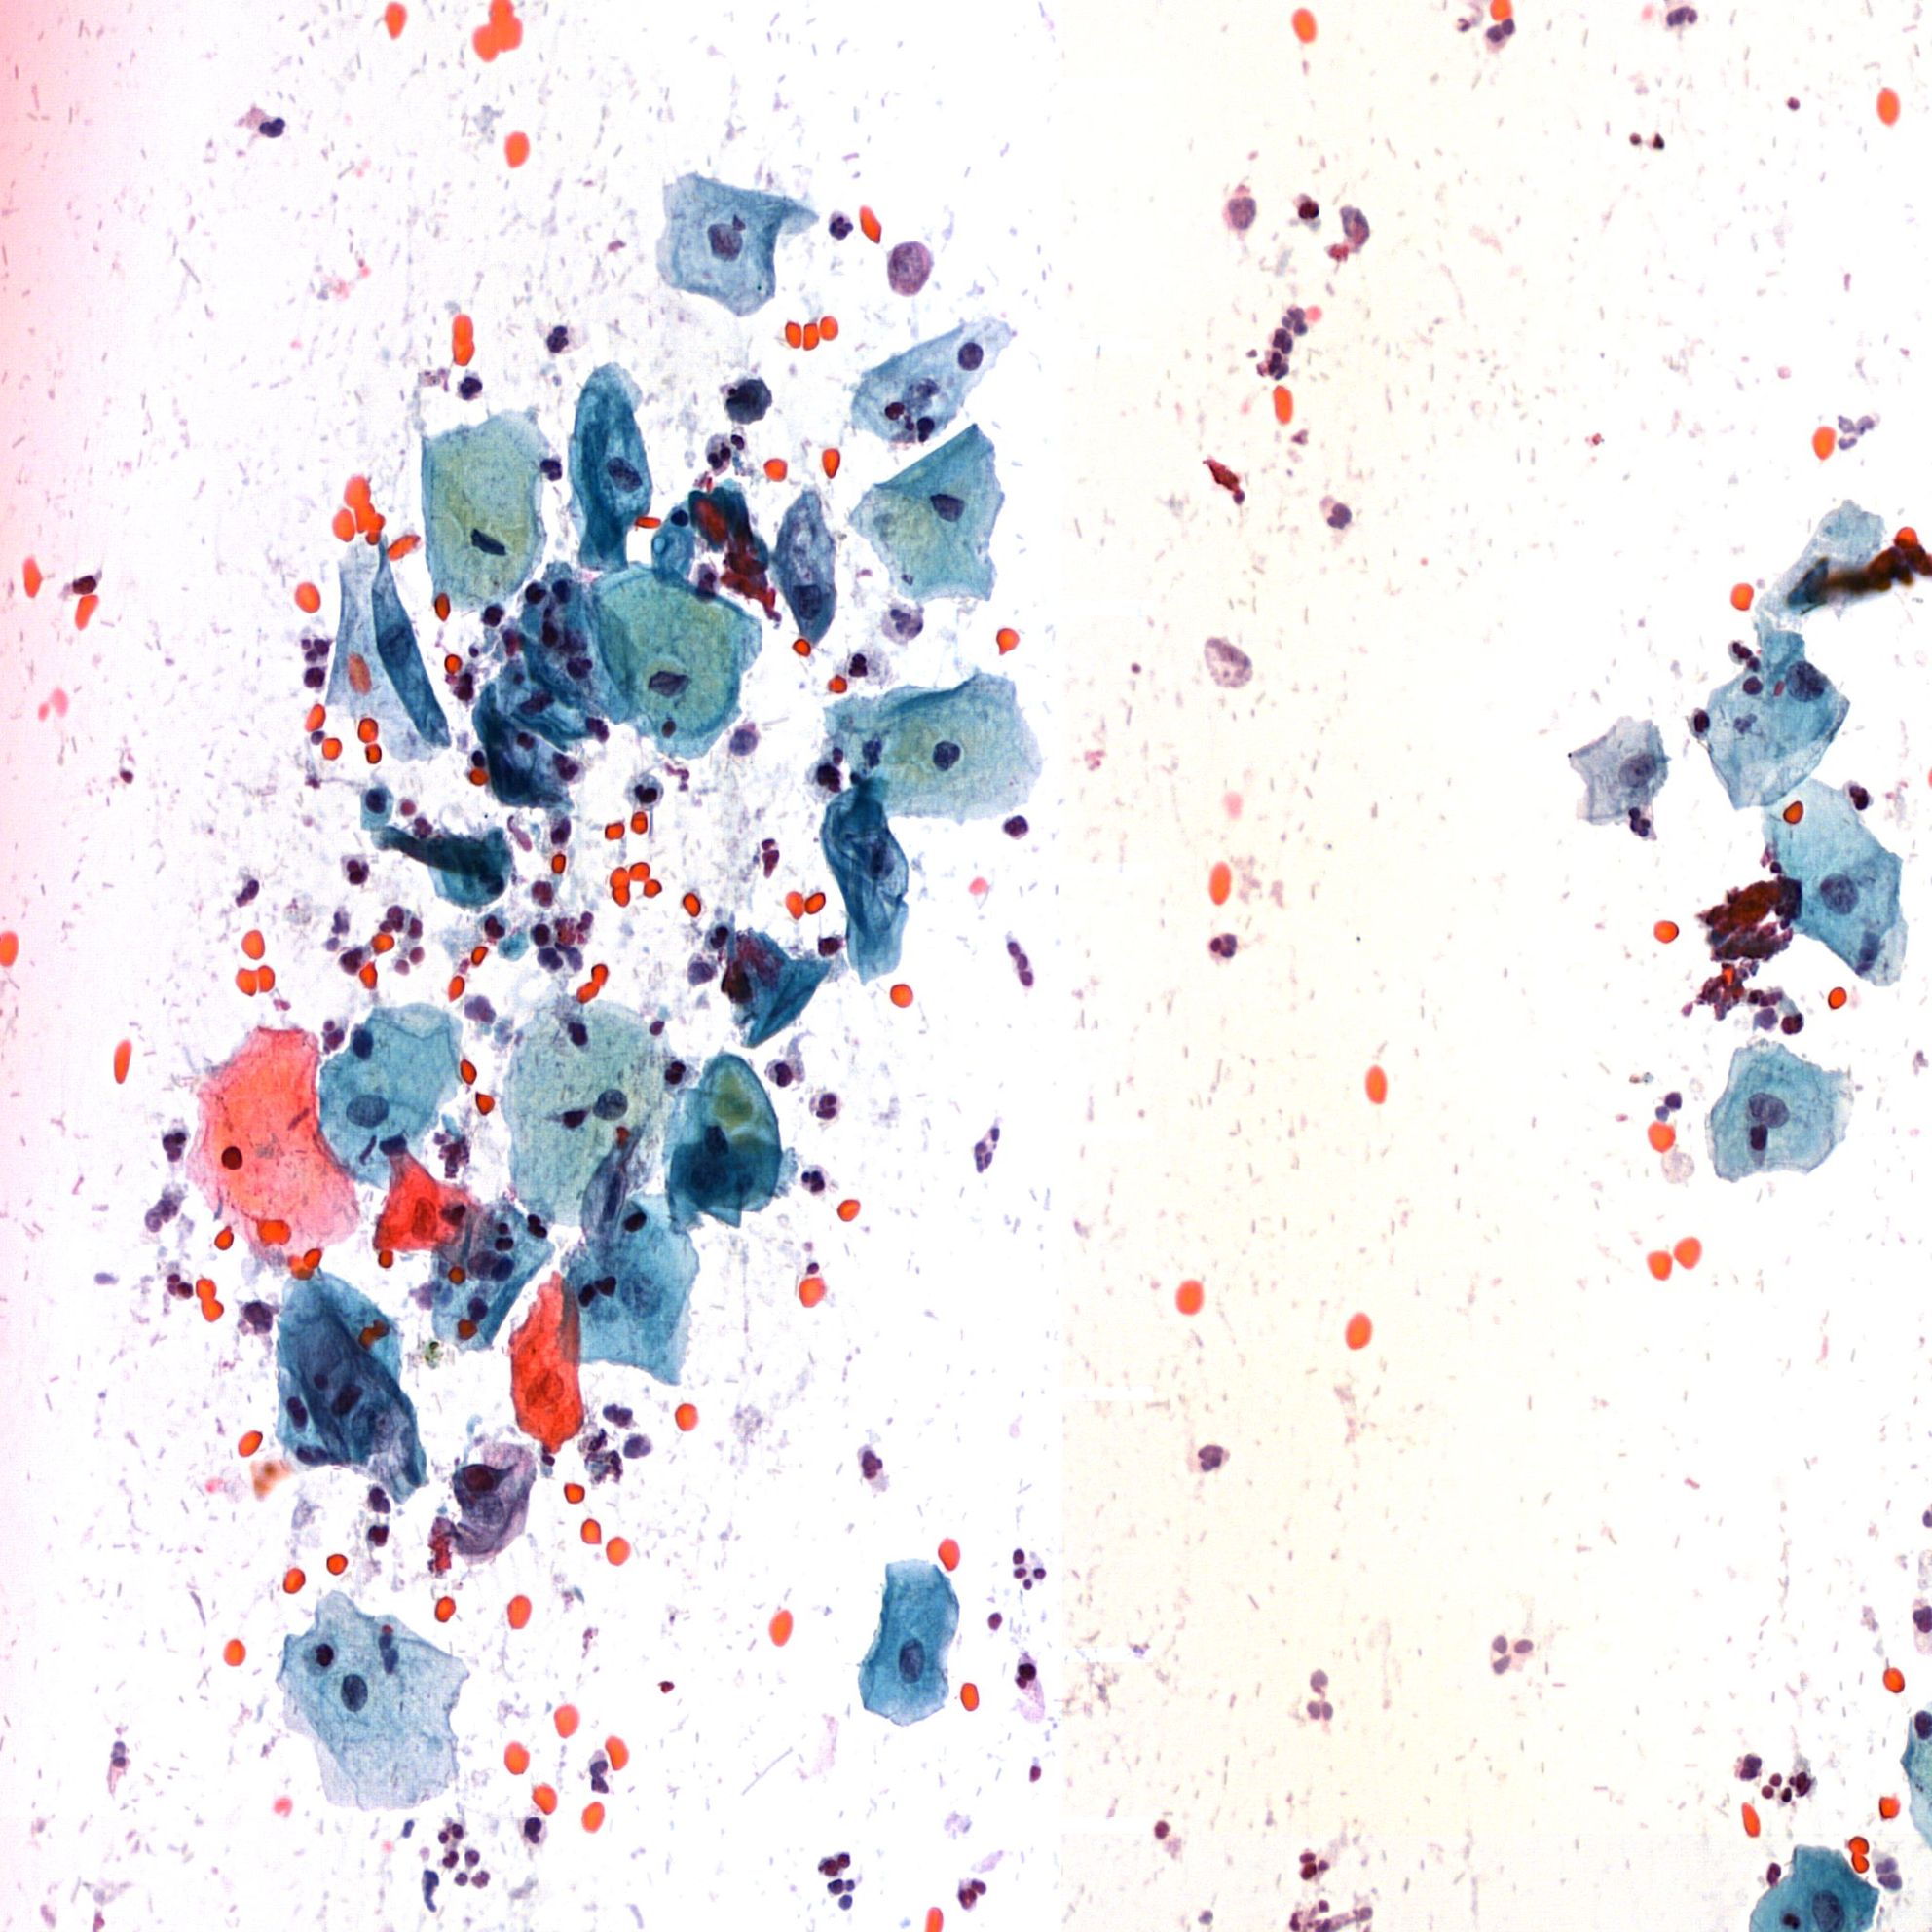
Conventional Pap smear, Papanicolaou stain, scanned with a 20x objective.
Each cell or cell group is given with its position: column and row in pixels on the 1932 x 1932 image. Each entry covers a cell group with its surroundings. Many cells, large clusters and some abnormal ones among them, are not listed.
Abnormal epithelial cells: column 730, row 245; column 932, row 519; column 1775, row 720; column 1843, row 887; column 387, row 1102; column 910, row 1641; column 1828, row 1897
Normal, NILM: column 1781, row 1110; column 480, row 1276; column 344, row 1373; column 371, row 1704